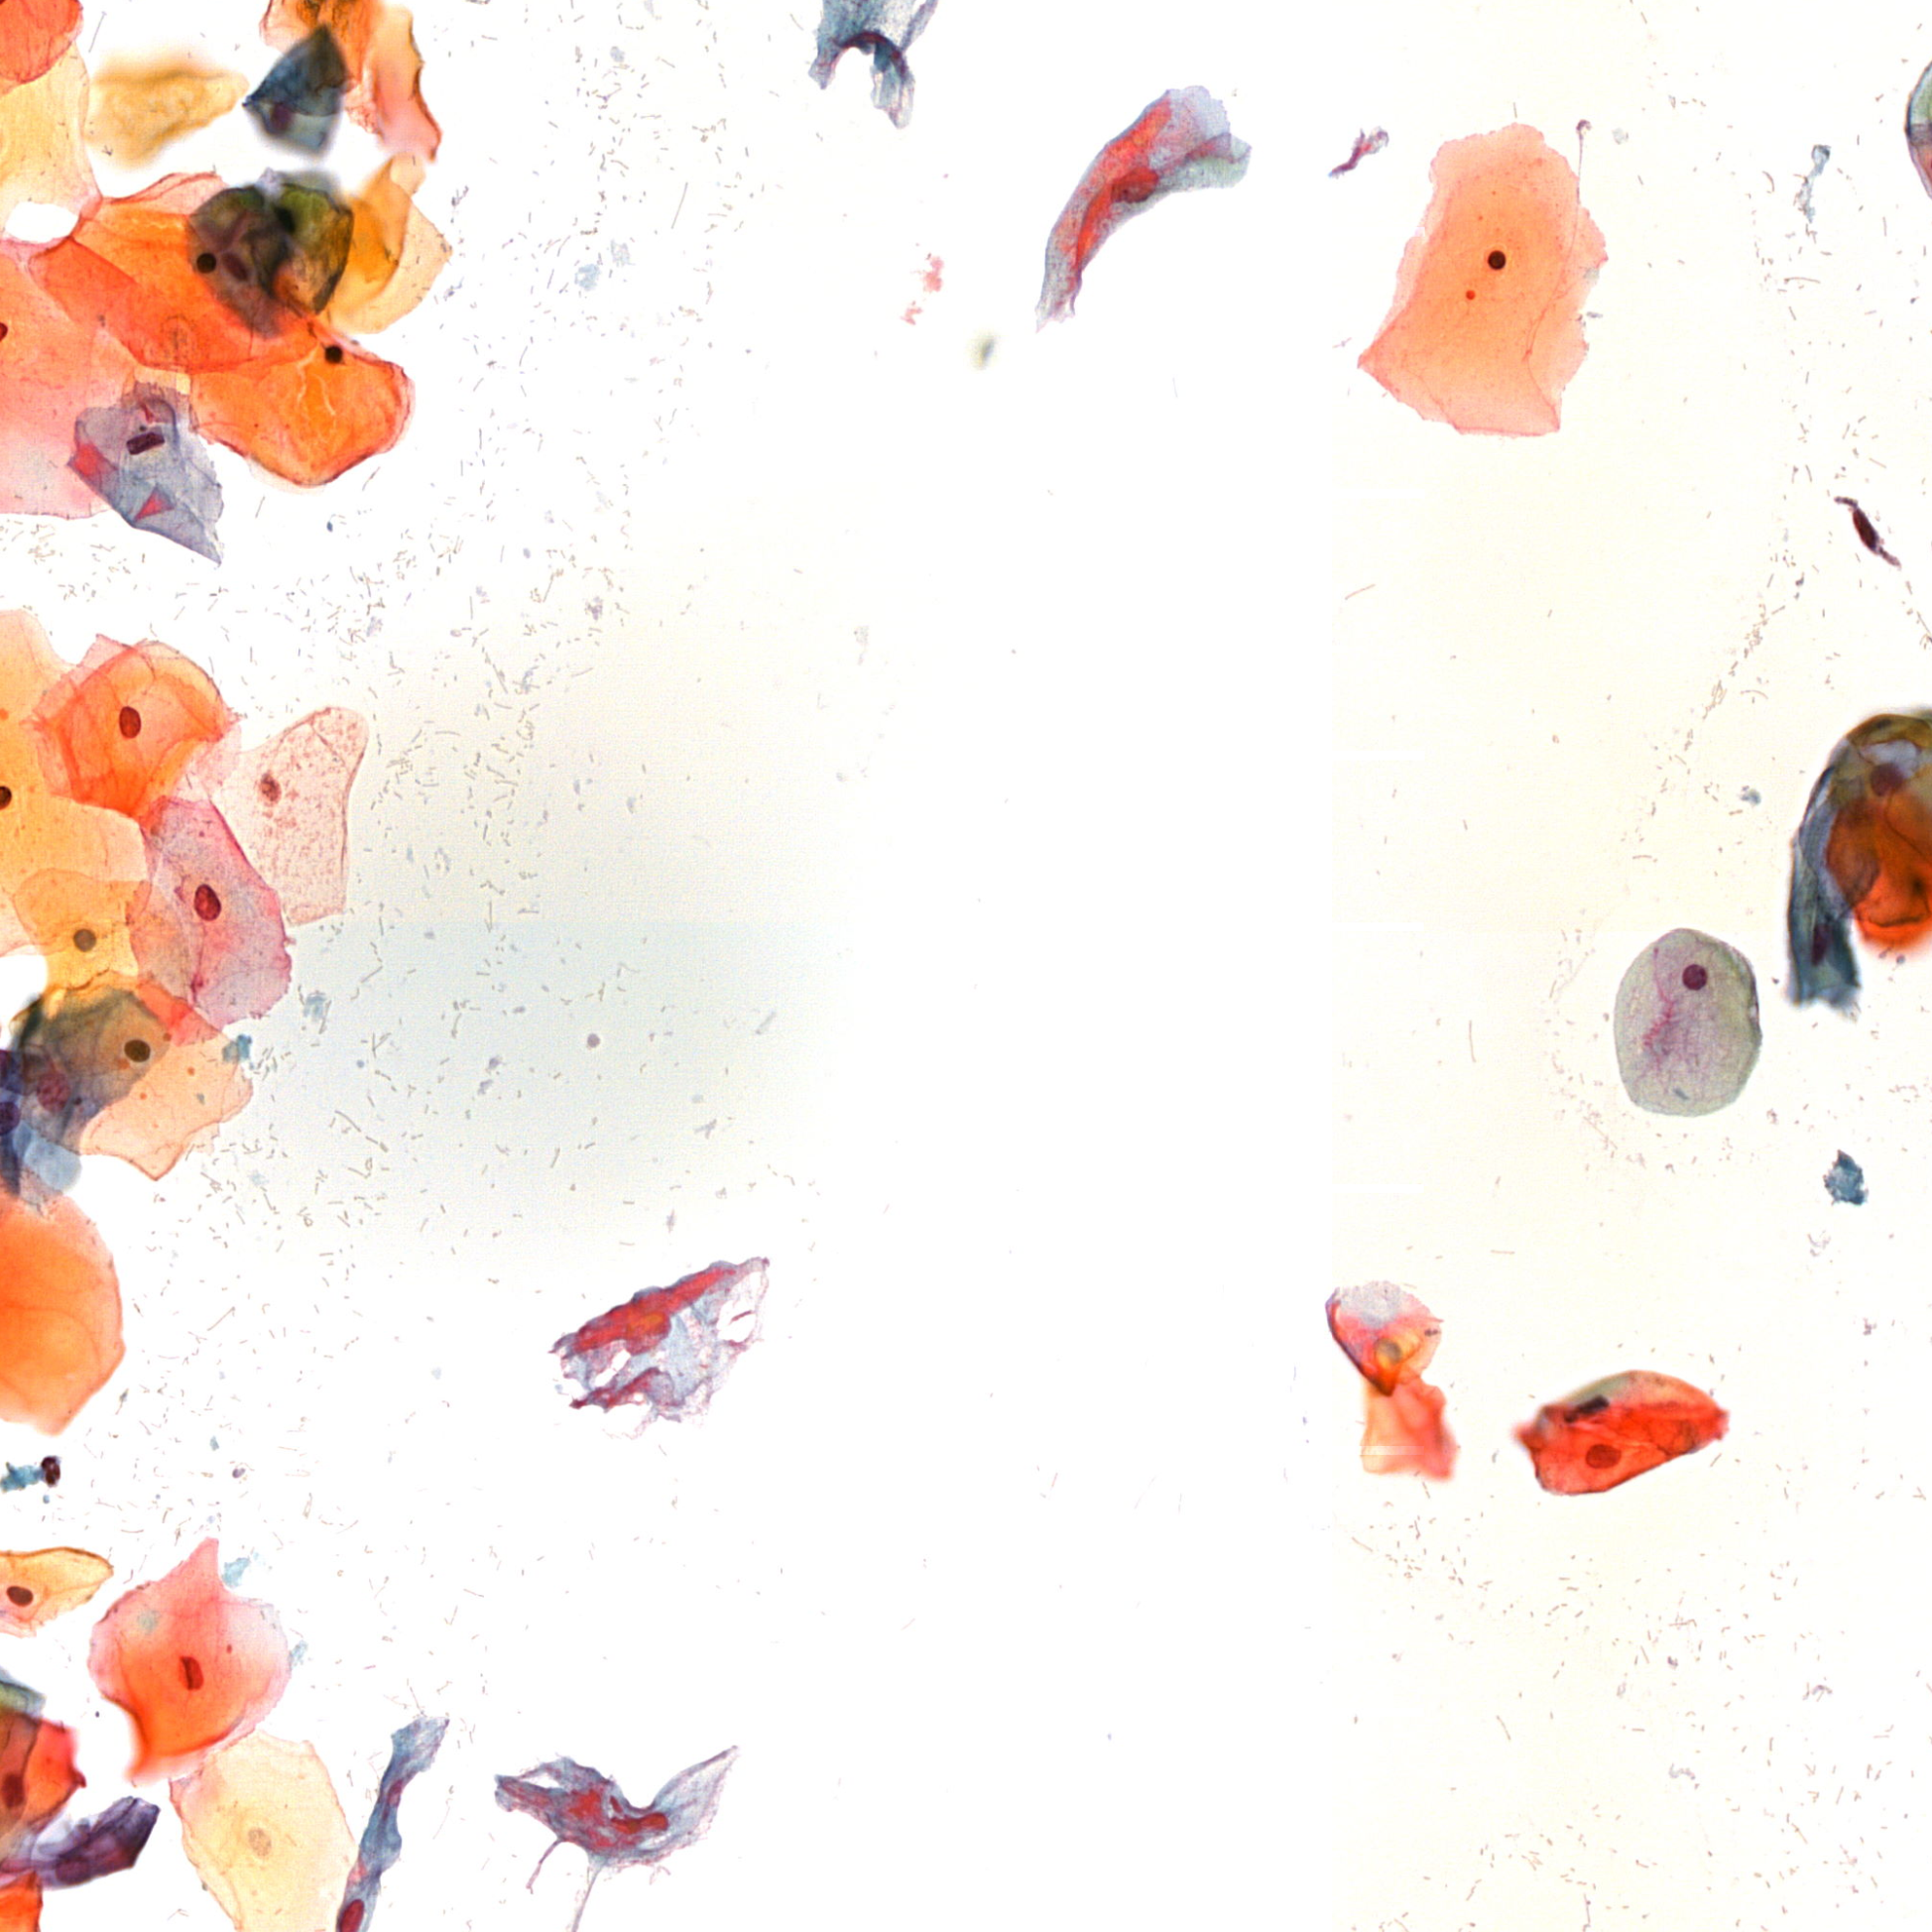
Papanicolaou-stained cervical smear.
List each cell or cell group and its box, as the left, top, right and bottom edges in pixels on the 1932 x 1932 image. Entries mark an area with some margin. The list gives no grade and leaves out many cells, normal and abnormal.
Negative for intraepithelial lesion or malignancy (NILM) at left=1522, top=841, right=1853, bottom=1206